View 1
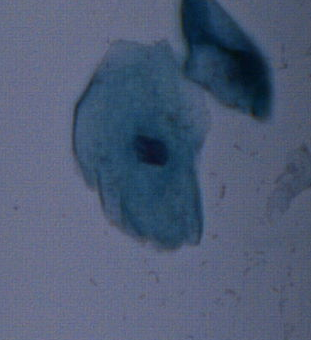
Cervical cytology (conventional smear), Papanicolaou stain.
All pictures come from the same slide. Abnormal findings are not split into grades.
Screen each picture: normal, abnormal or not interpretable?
Read as normal cells (NILM).
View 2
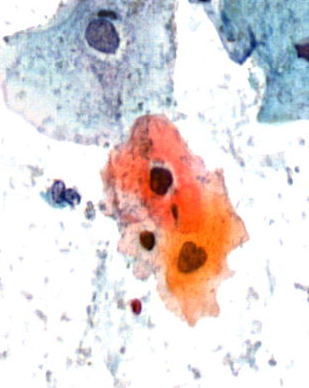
Normal cells (NILM).
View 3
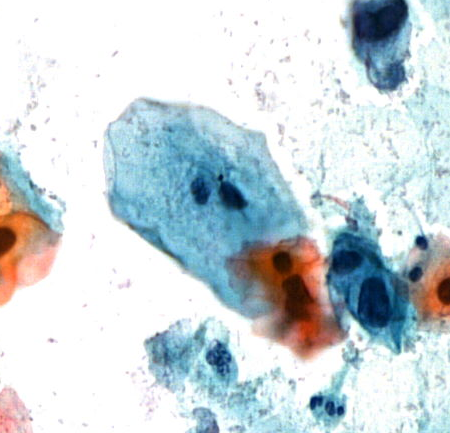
Read as abnormal cells (epithelial cell abnormality).
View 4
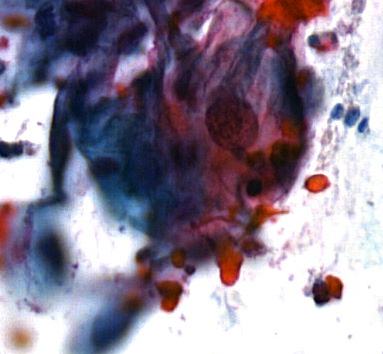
Classified as abnormal cells (epithelial cell abnormality).
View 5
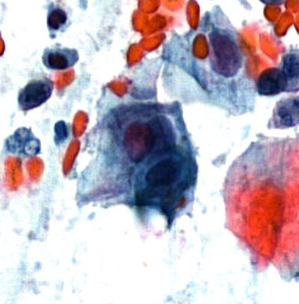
Classified as abnormal cells (epithelial cell abnormality).